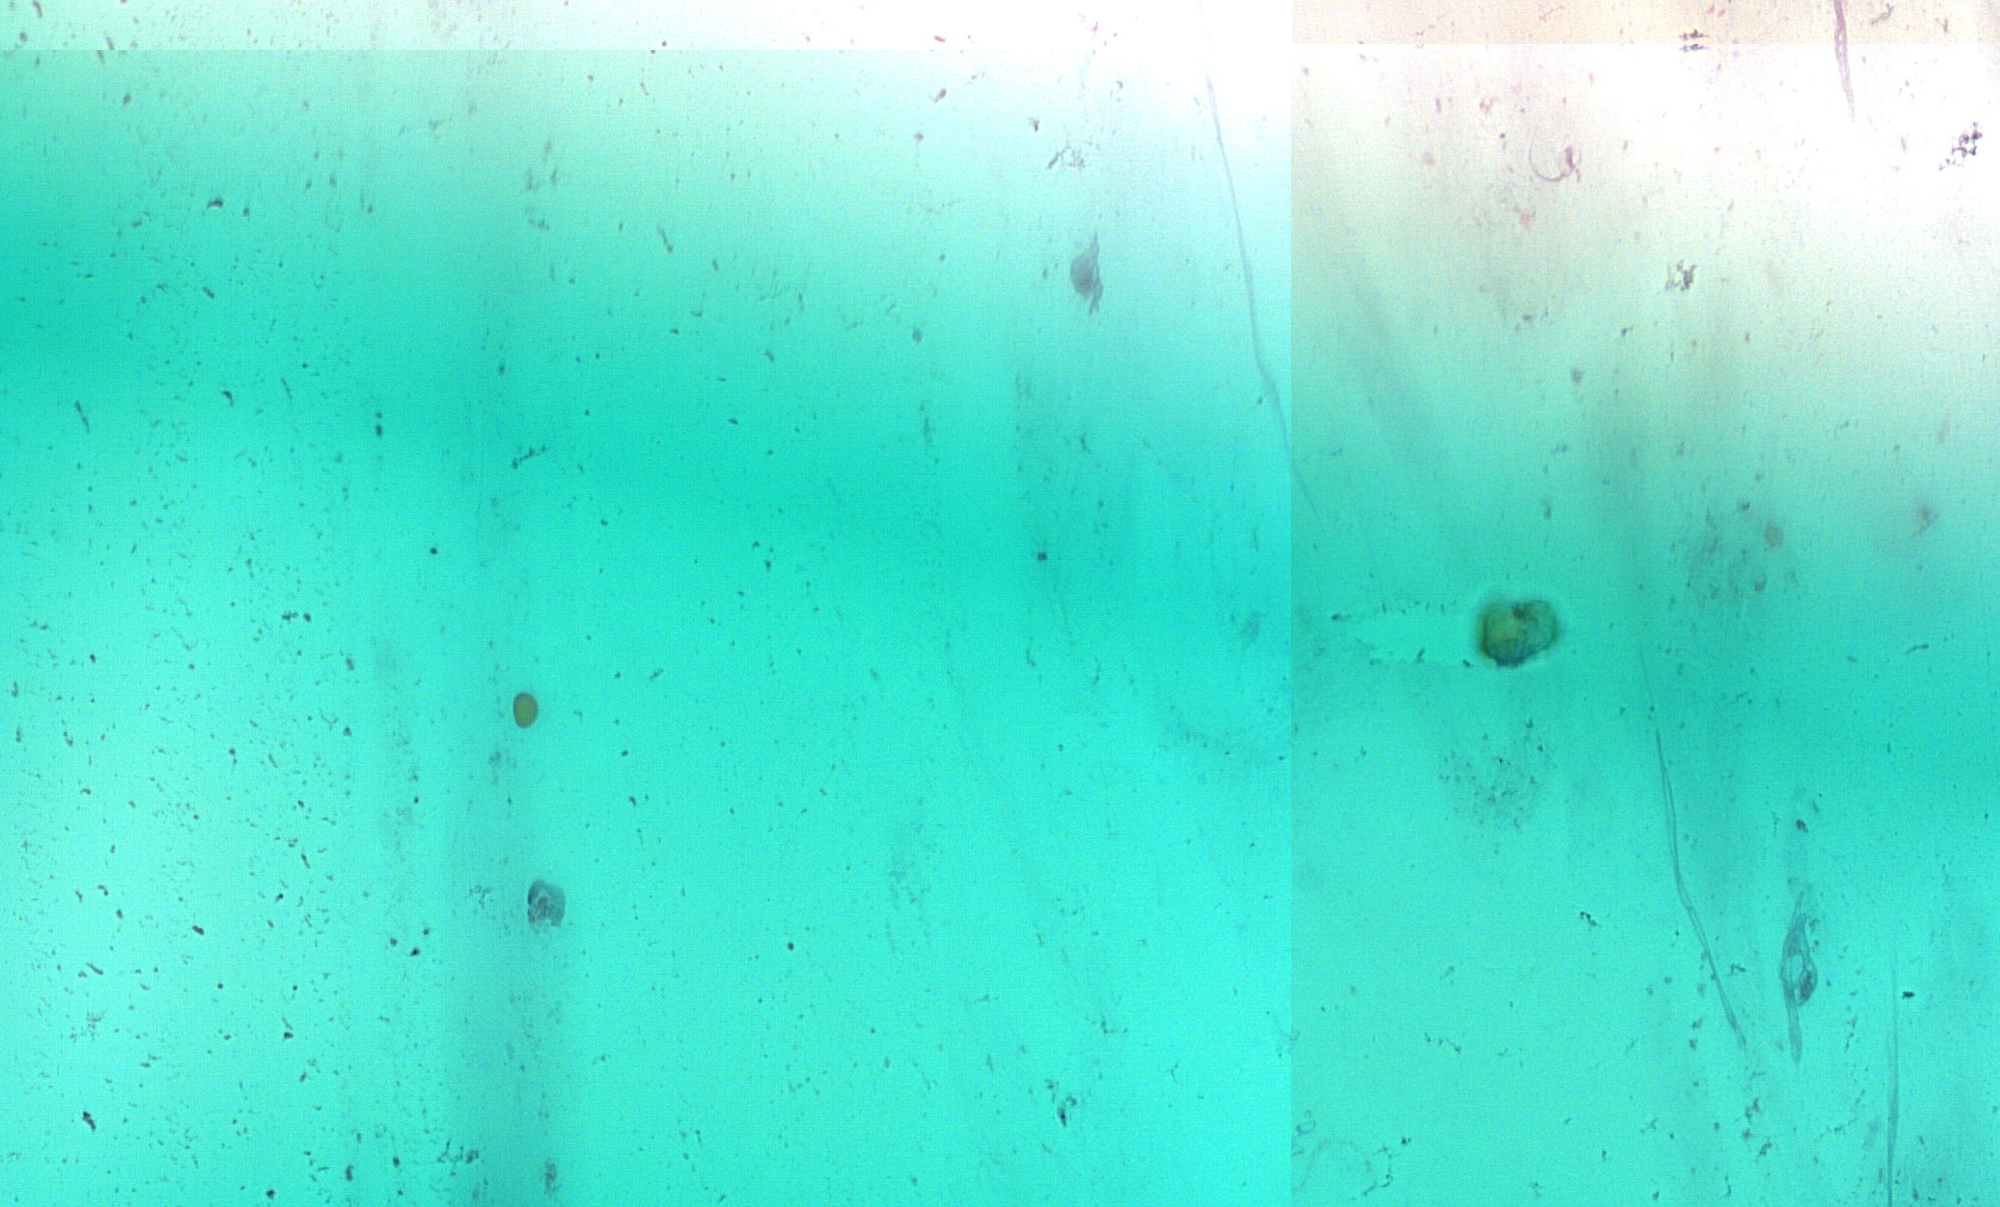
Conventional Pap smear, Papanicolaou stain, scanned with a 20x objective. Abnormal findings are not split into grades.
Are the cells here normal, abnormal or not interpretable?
Seen here: unsuitable for assessment.